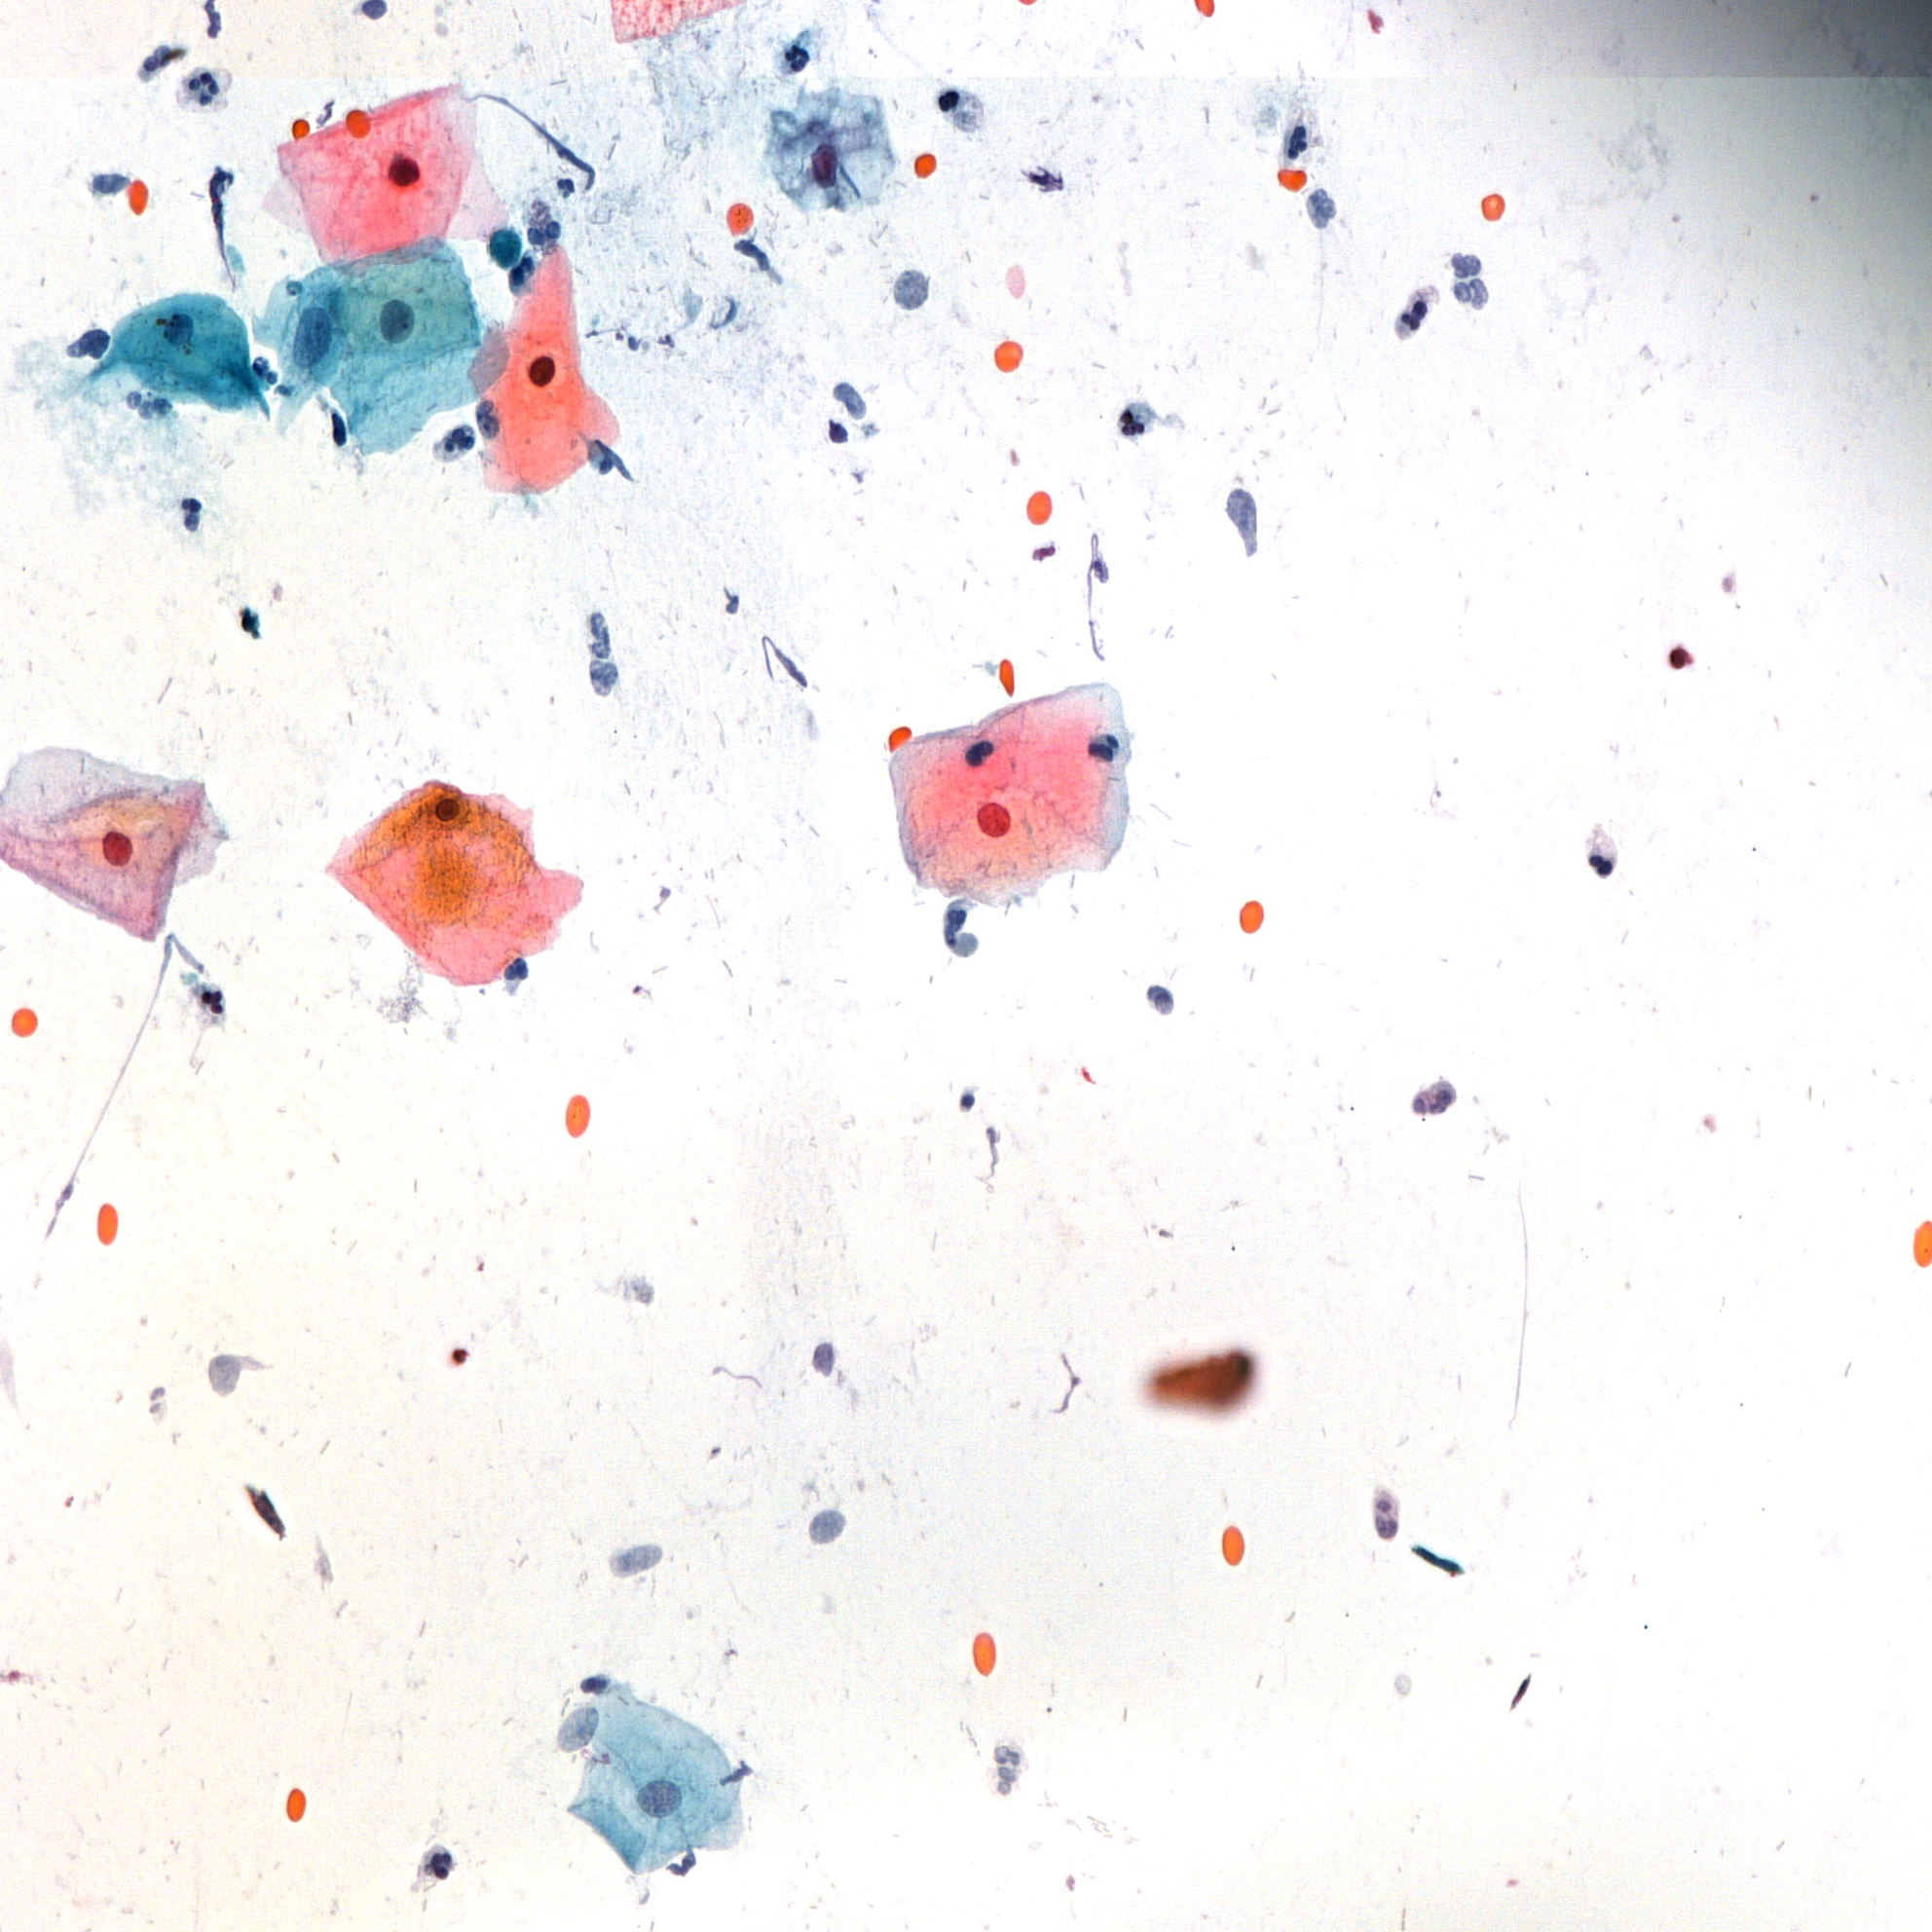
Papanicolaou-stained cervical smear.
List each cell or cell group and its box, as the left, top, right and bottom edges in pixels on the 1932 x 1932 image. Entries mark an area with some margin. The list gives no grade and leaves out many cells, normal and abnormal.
Abnormal cells (epithelial cell abnormality) at left=182, top=10, right=595, bottom=541